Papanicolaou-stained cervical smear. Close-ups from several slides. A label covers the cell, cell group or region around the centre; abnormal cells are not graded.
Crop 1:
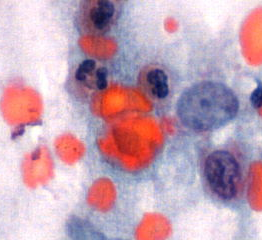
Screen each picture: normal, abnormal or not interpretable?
Seen here: abnormal epithelial cells.
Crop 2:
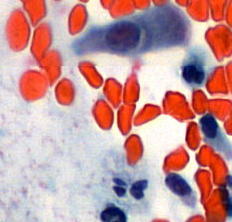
Seen here: normal cells (NILM).
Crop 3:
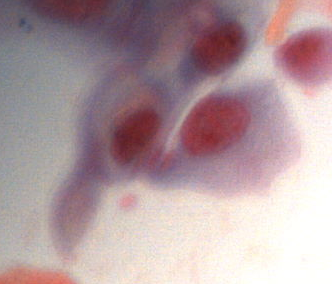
Read as abnormal epithelial cells.
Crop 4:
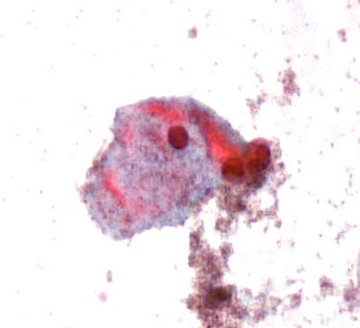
Normal cells (NILM).
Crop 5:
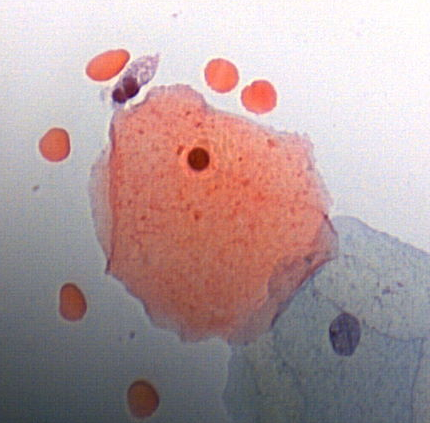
Normal cells (NILM).
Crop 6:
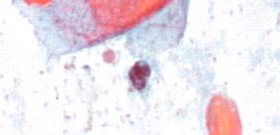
Seen here: unsuitable for assessment.
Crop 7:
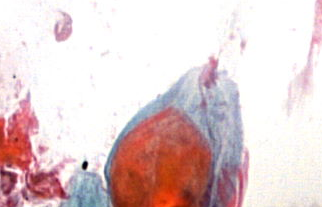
Abnormal epithelial cells.
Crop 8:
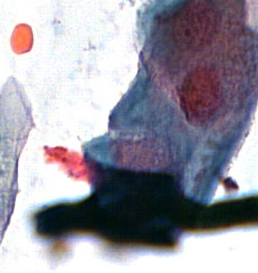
Classified as abnormal epithelial cells.